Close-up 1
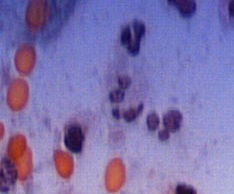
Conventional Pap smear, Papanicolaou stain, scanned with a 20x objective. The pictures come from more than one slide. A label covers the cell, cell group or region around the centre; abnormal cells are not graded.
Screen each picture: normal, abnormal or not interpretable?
Interpretation: unsuitable for assessment.
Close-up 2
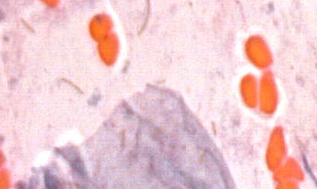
Classified as unsuitable for assessment.
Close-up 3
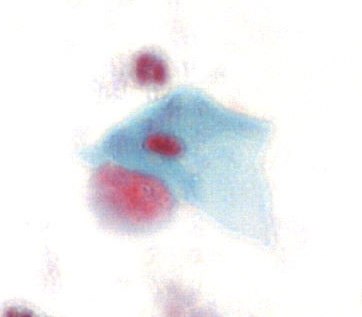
Read as unsuitable for assessment.
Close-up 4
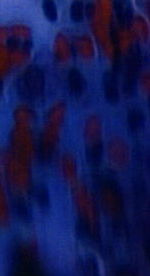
Classified as unsuitable for assessment.